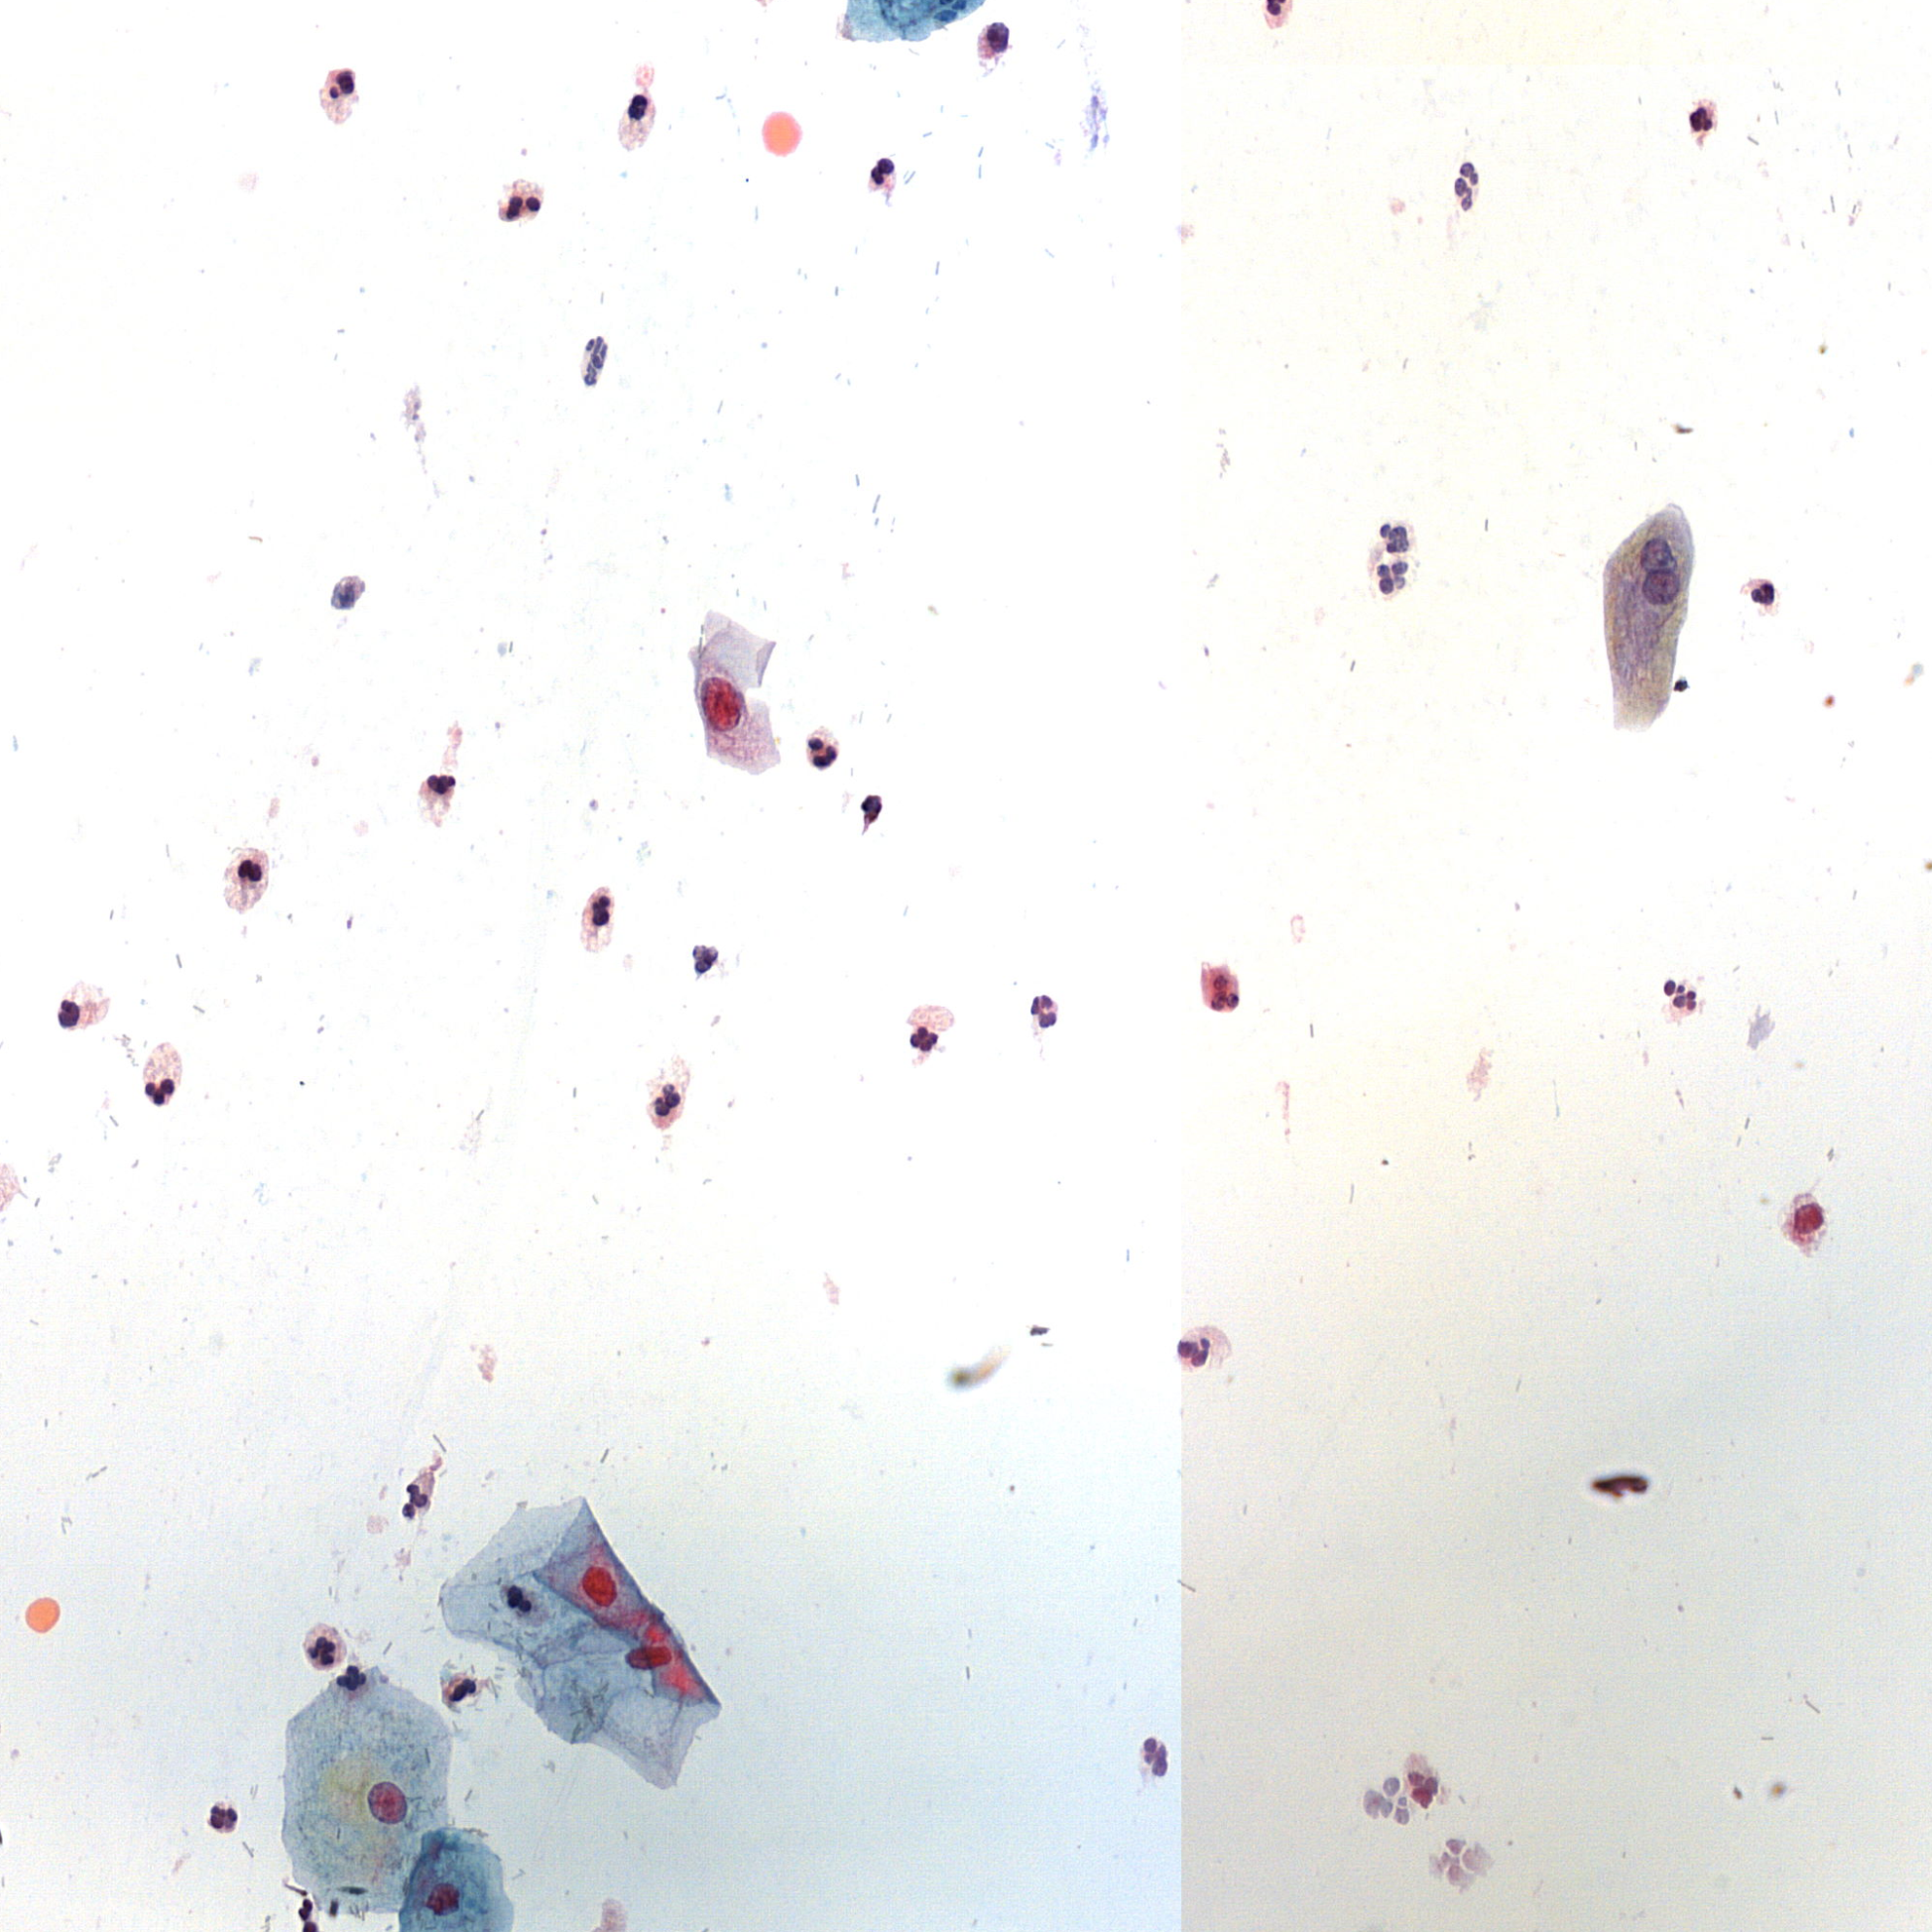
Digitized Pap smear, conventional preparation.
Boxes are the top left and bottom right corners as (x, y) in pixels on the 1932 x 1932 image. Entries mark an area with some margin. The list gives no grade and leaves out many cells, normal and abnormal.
Not interpretable at (752, 0), (1053, 129)
Epithelial cell abnormality at (605, 517), (869, 856)